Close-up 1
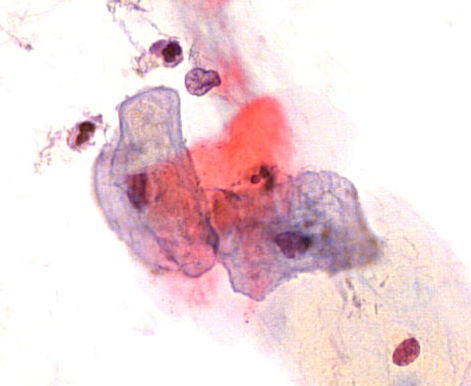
Cervical cytology (conventional smear), Papanicolaou stain.
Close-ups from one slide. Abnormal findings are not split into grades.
Screening result: no epithelial abnormality (NILM)
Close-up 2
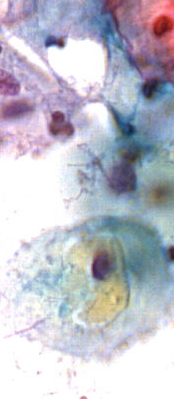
Screening result: no epithelial abnormality (NILM)
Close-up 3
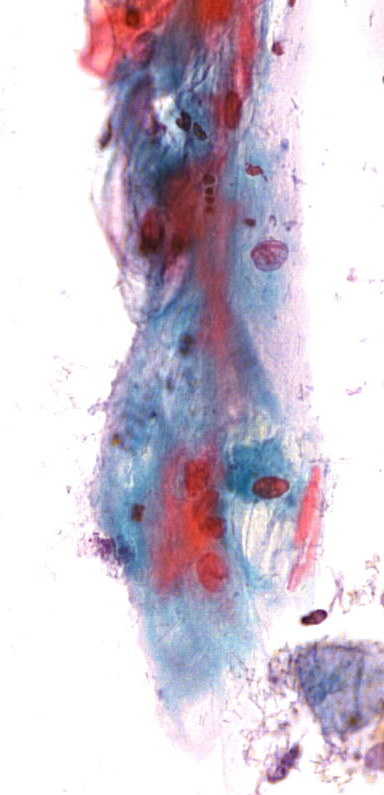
Screening result: no epithelial abnormality (NILM)
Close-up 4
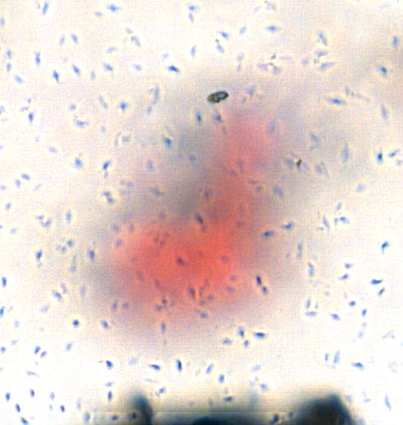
Screening result: not interpretable
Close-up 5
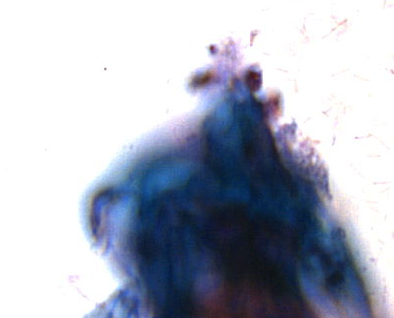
Screening result: not interpretable
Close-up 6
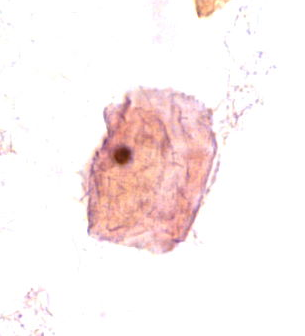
Screening result: no epithelial abnormality (NILM)